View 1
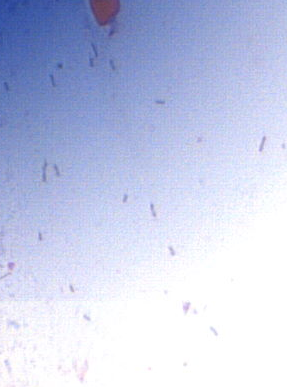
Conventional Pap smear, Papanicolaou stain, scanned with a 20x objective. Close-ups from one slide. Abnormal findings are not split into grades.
Not suitable for evaluation.
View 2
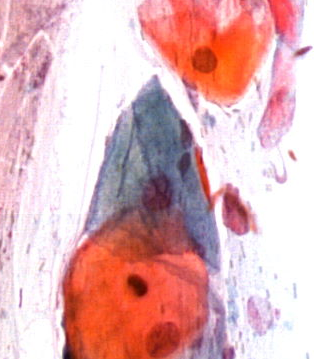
Read as normal, NILM.
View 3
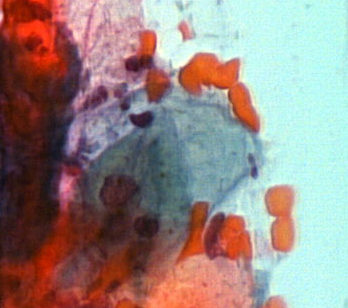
Read as normal, NILM.
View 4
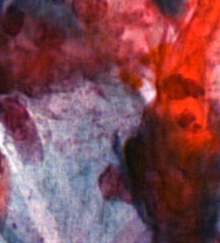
Not suitable for evaluation.